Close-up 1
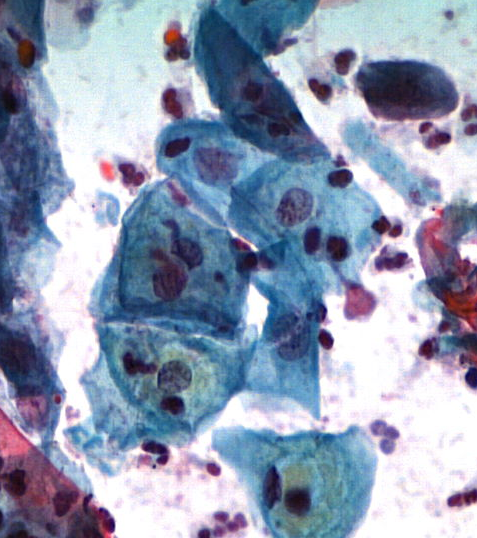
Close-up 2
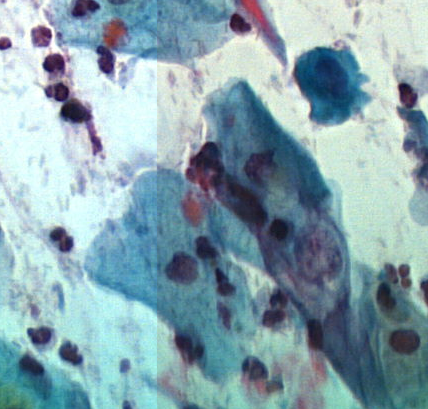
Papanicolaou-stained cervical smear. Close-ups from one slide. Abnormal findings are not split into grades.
Close-up 1: abnormal cells (epithelial cell abnormality)
Close-up 2: normal, NILM